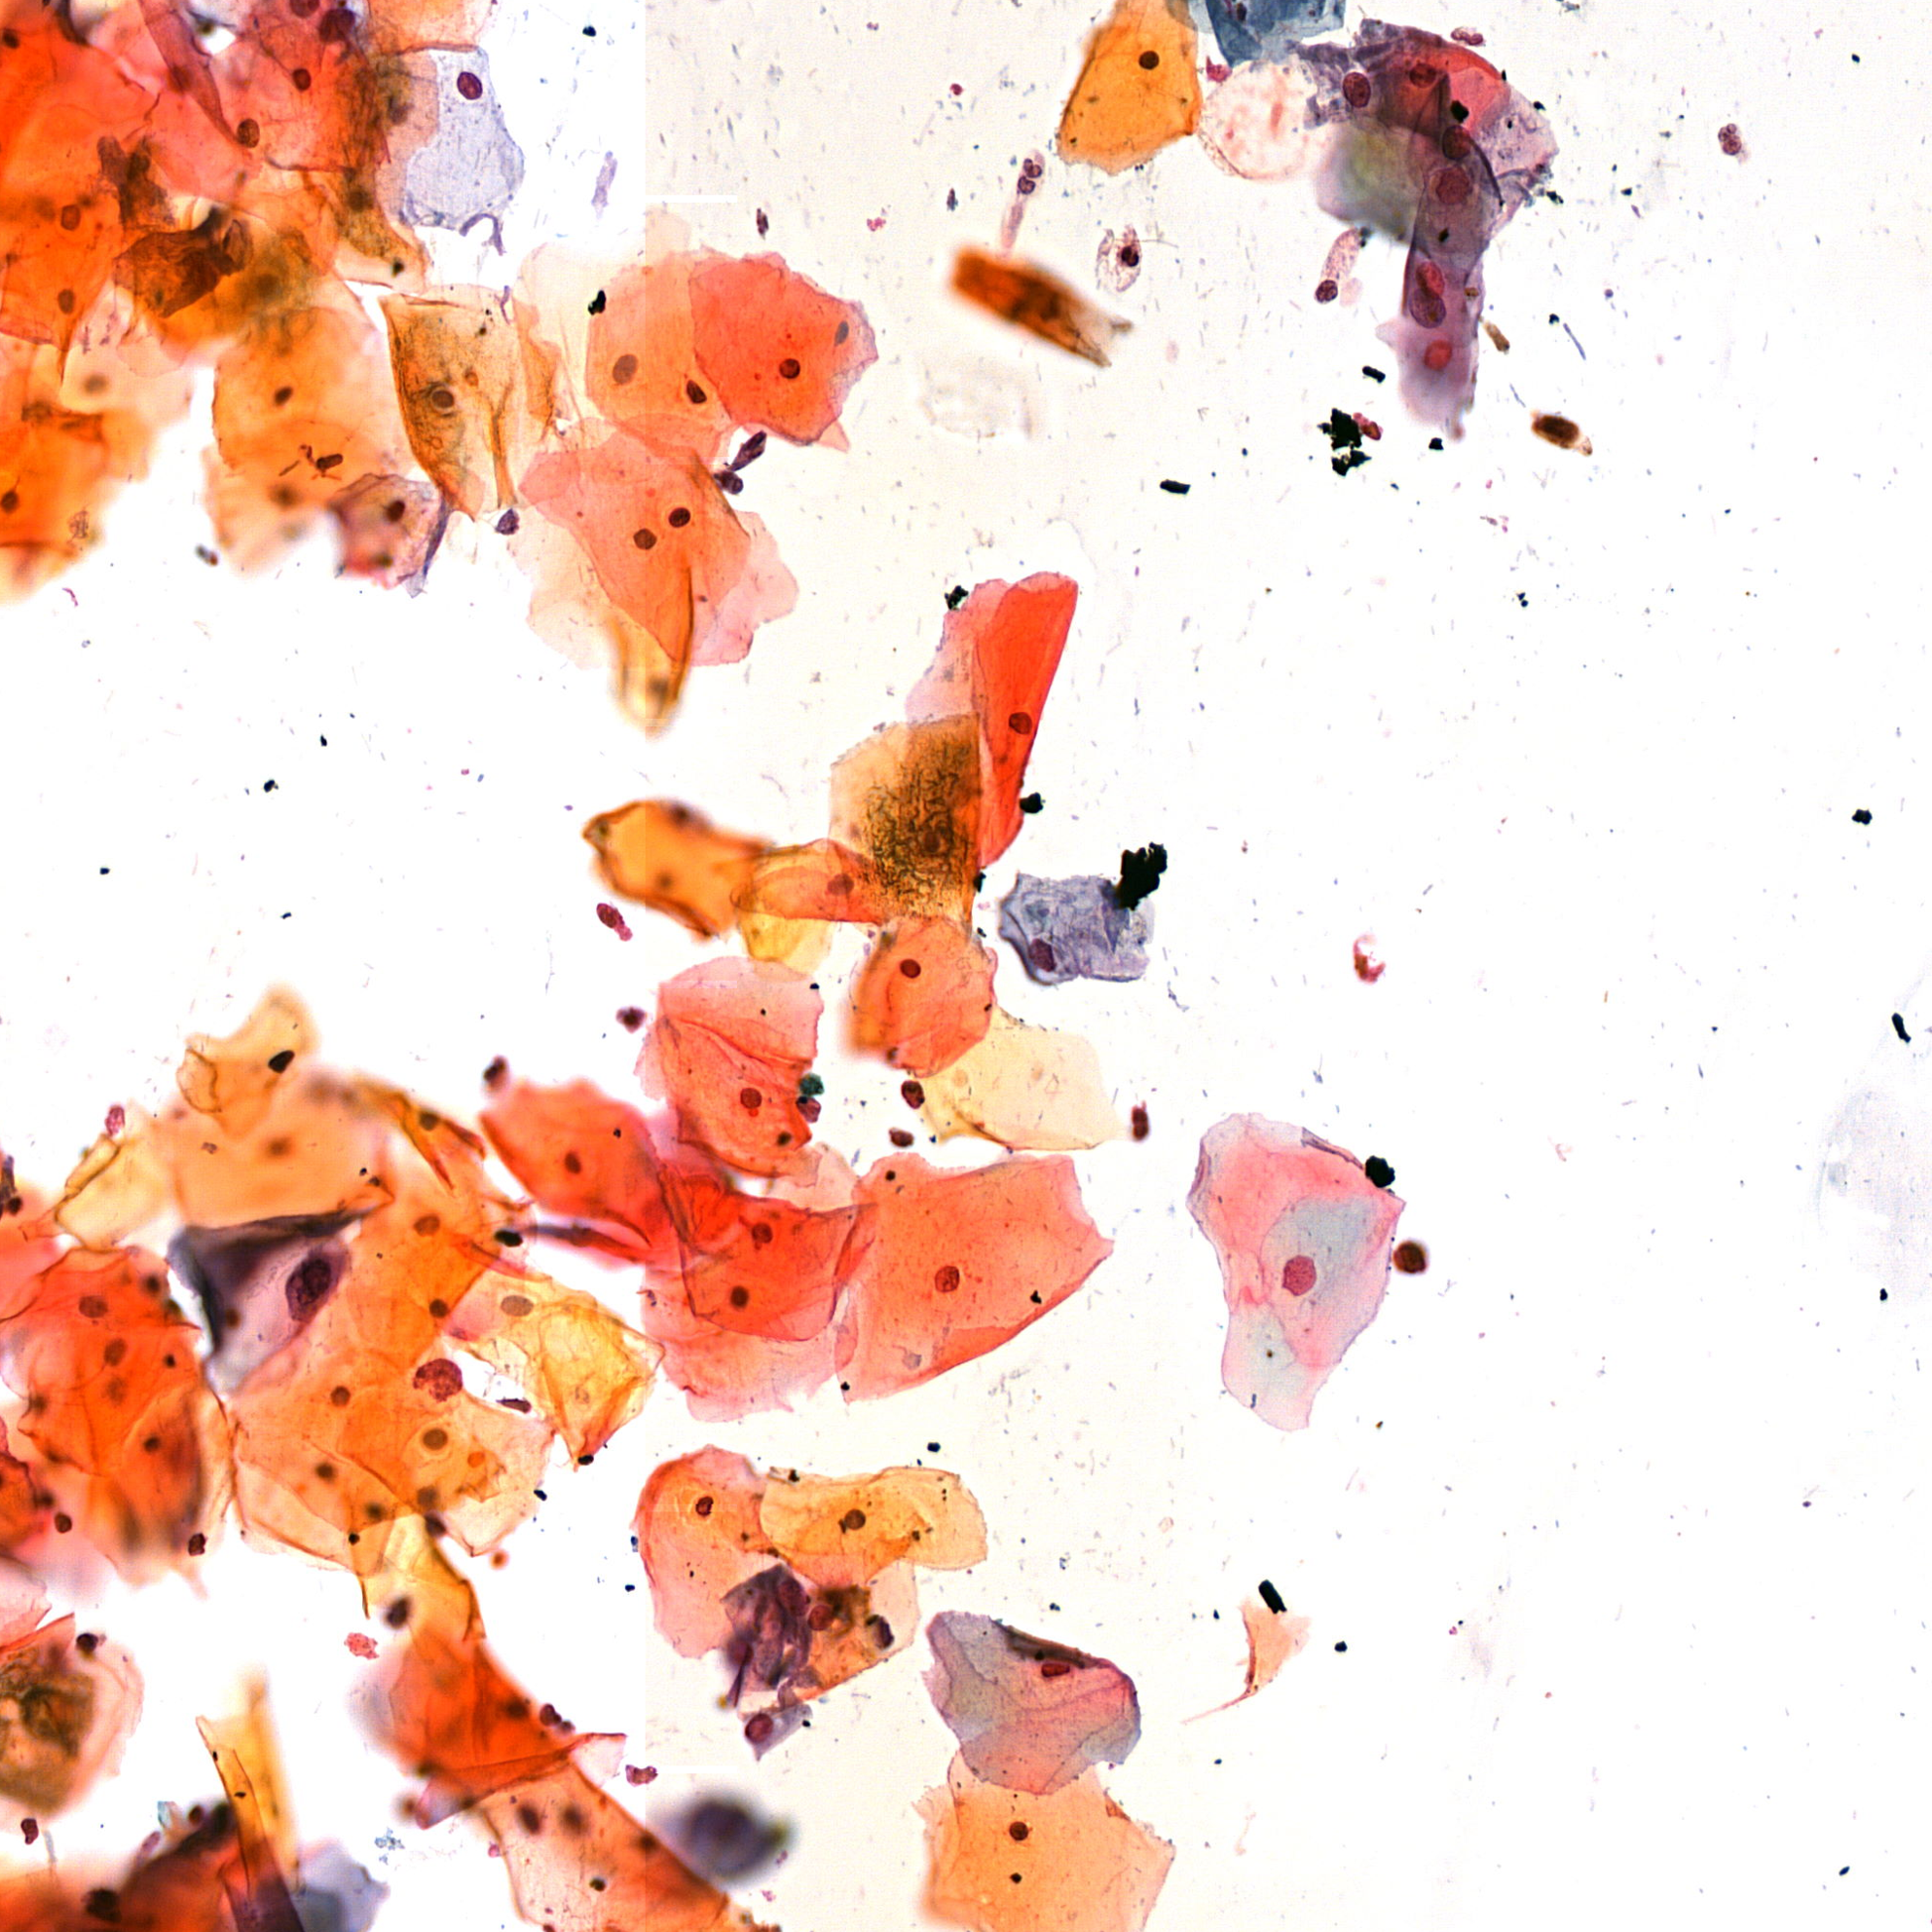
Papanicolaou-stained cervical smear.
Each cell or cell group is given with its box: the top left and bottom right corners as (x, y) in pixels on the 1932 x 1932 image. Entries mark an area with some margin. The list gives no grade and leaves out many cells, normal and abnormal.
Abnormal cells (epithelial cell abnormality) at (1124, 0), (1419, 141)